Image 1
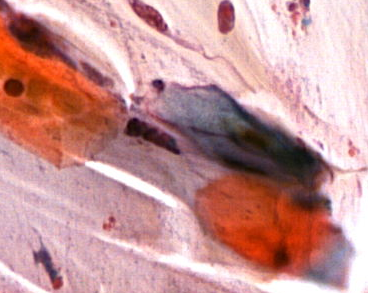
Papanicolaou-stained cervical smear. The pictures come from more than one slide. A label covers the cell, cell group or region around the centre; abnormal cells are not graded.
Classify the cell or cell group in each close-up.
Unsuitable for assessment.
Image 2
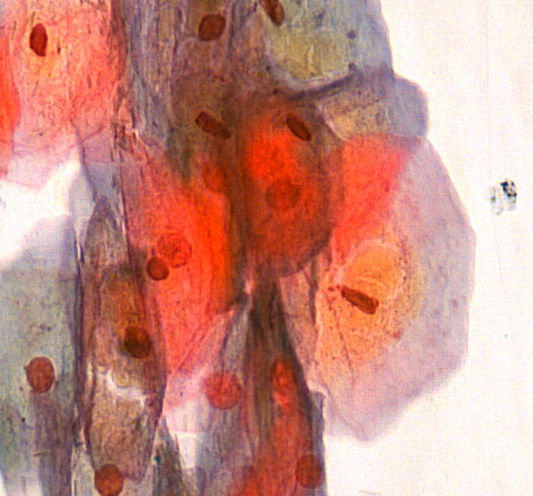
Interpretation: normal, NILM.
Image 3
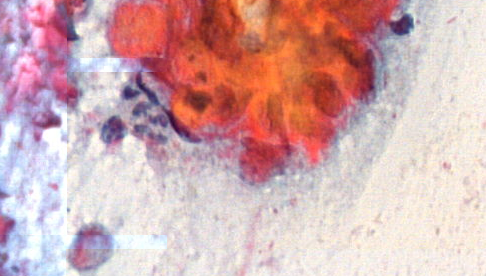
Epithelial cell abnormality.